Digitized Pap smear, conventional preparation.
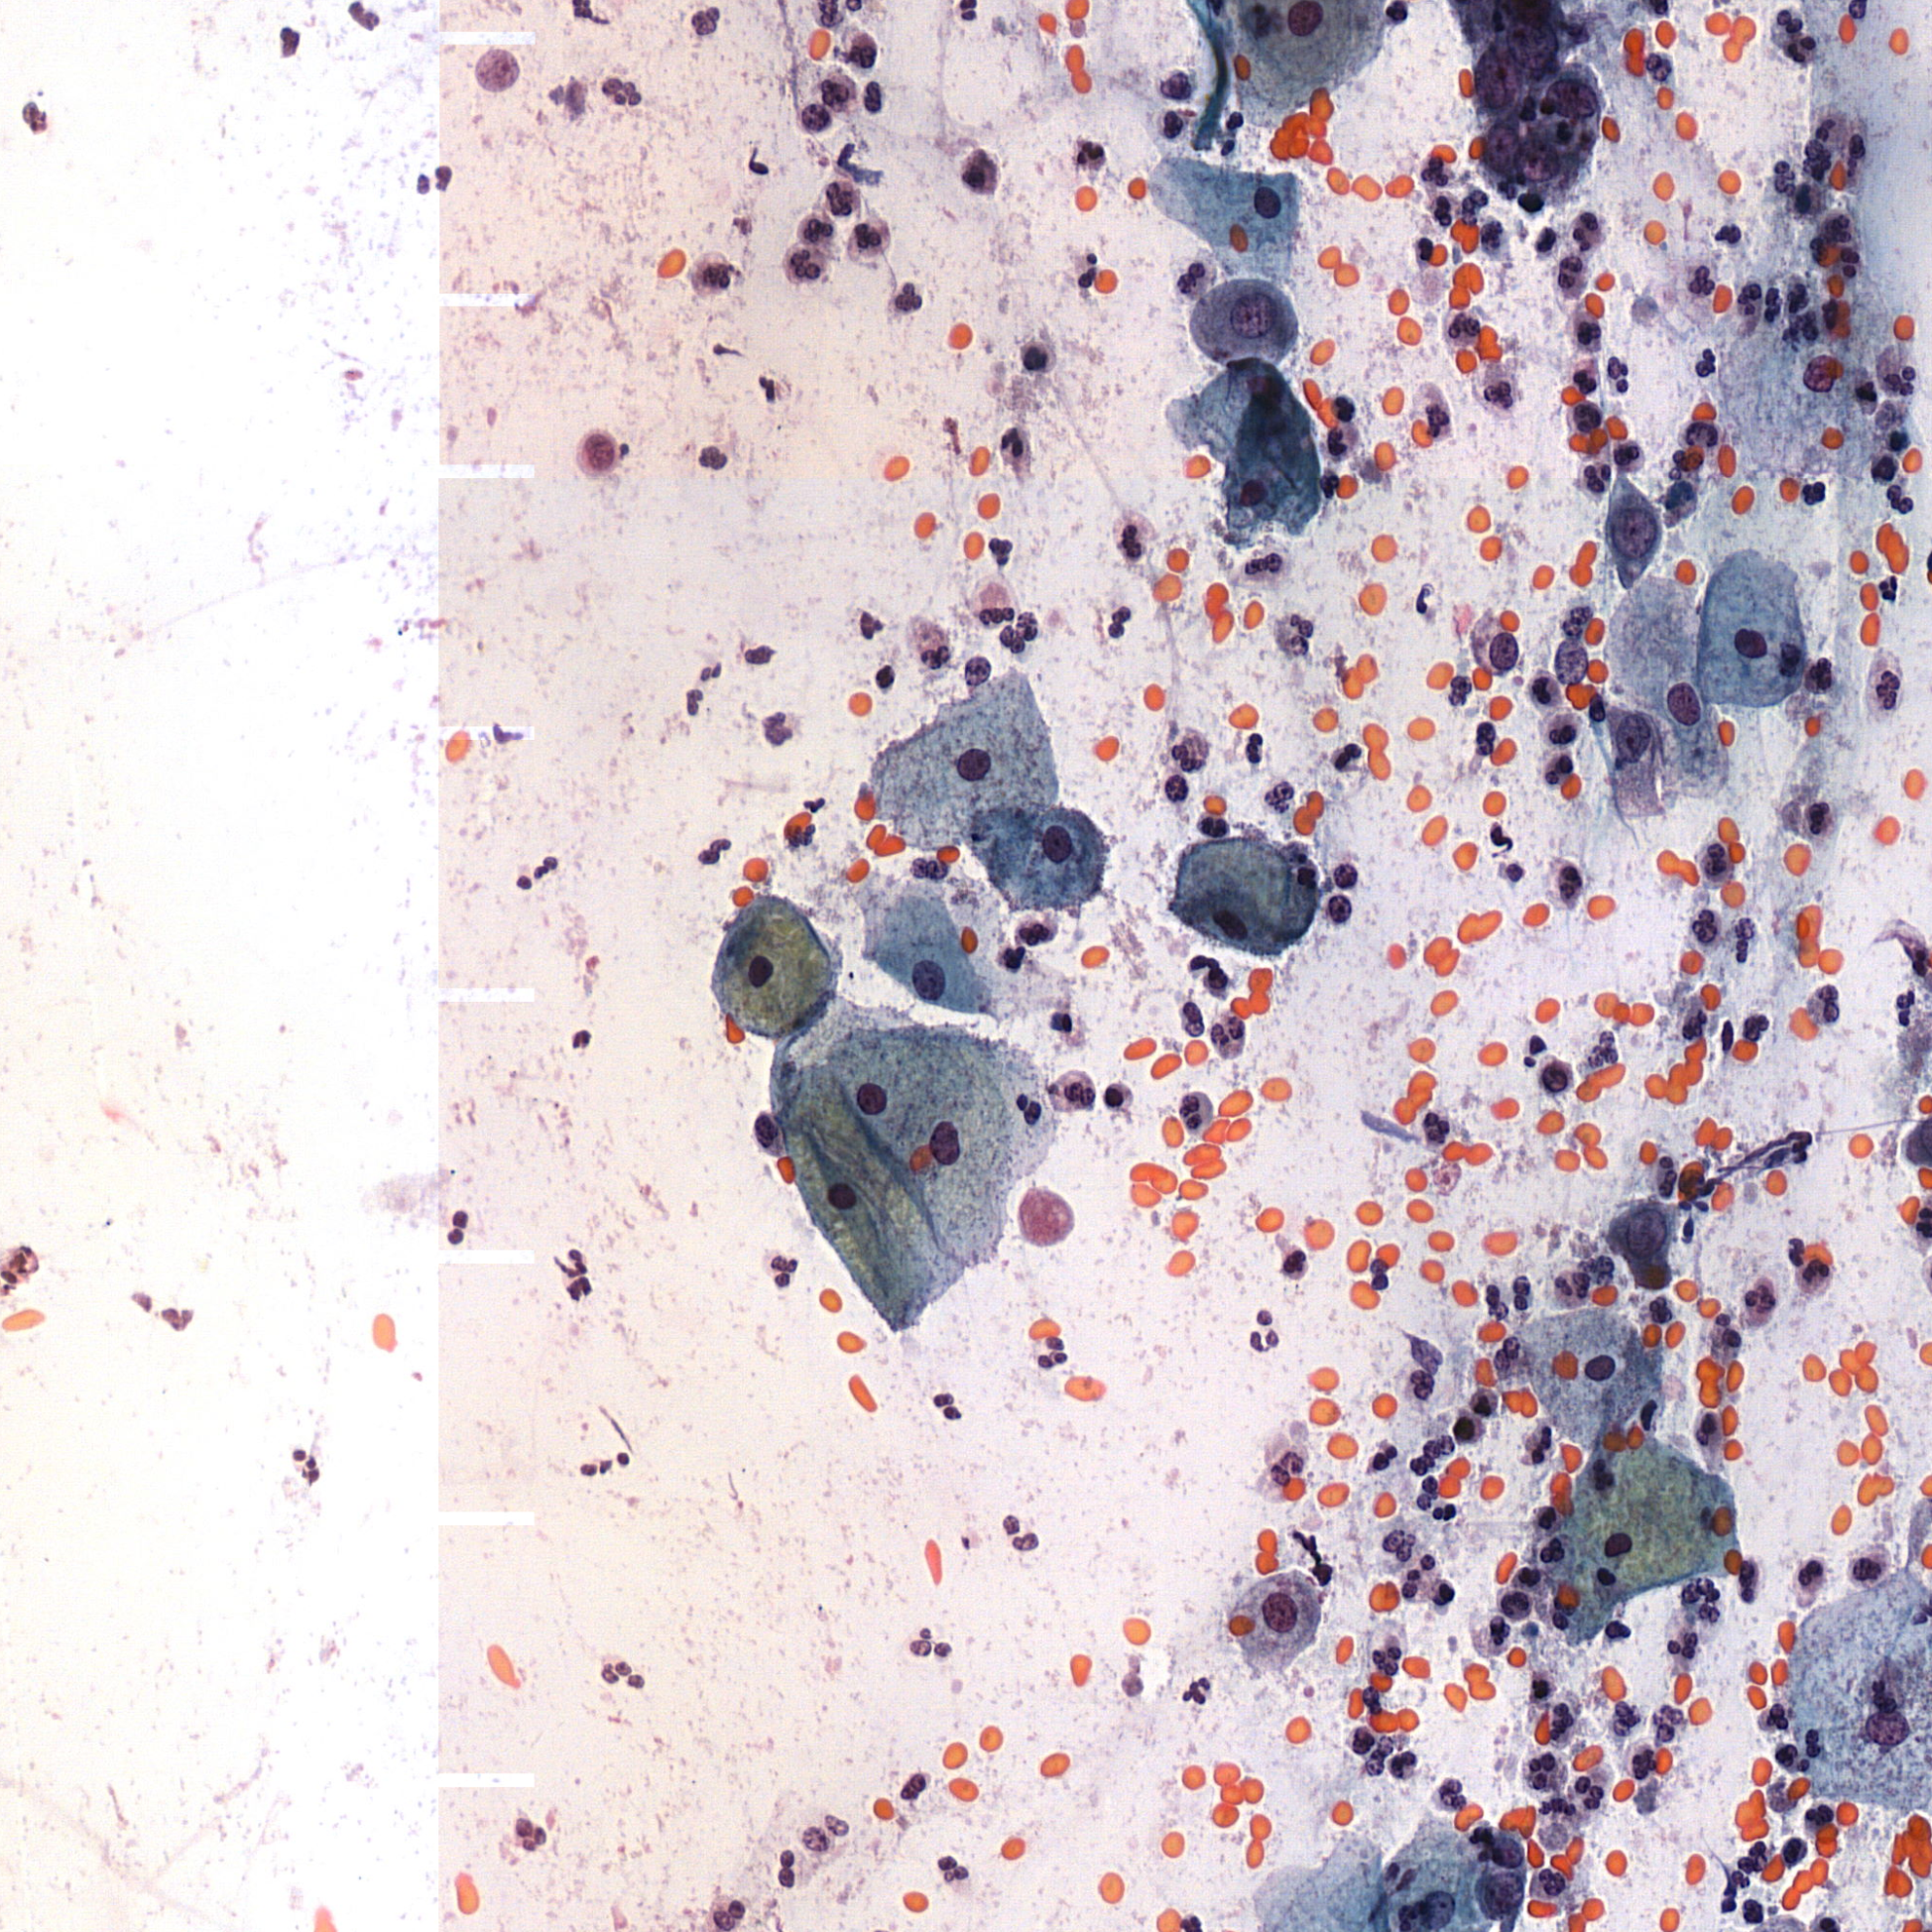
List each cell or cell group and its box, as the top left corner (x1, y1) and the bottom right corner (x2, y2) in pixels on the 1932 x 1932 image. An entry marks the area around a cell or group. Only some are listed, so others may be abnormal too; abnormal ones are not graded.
1. Unsuitable for assessment: x1=1681, y1=76, x2=1931, y2=354